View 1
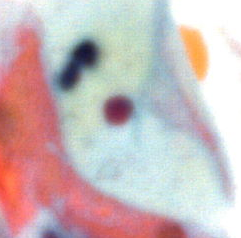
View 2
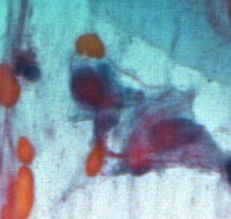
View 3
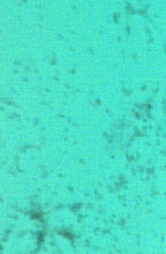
Digitized Pap smear, conventional preparation.
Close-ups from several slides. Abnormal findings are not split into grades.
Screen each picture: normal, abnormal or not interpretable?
View 1: unsuitable for assessment
View 2: epithelial cell abnormality
View 3: unsuitable for assessment